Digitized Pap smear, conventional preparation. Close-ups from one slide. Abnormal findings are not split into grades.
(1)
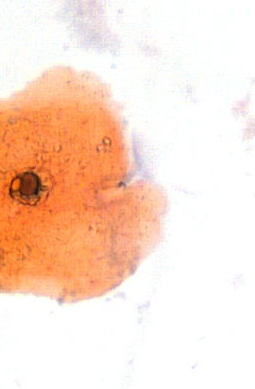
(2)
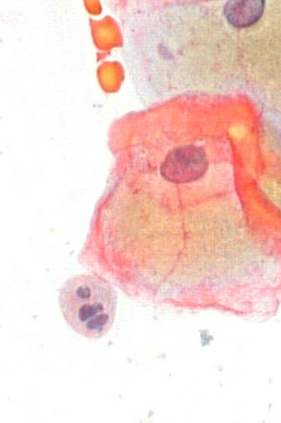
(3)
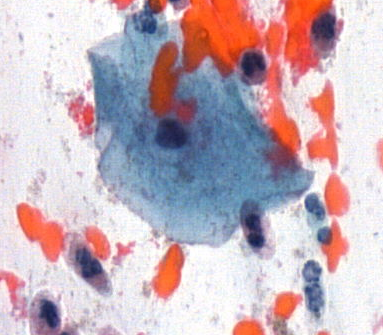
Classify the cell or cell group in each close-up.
Image 1: no epithelial abnormality (NILM)
Image 2: abnormal epithelial cells
Image 3: no epithelial abnormality (NILM)